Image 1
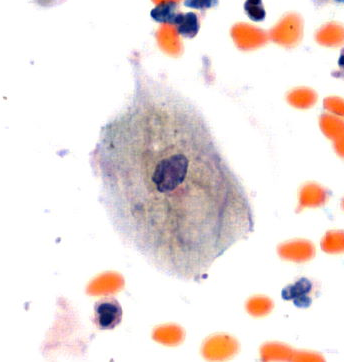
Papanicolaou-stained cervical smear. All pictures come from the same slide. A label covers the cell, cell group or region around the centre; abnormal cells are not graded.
Read as normal, NILM.
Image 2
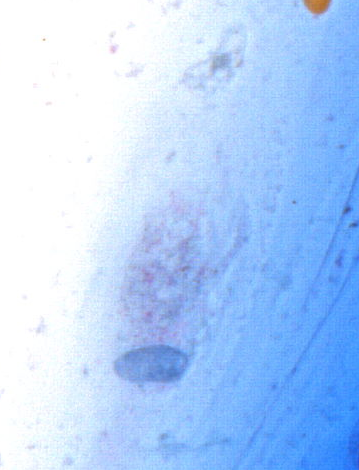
Seen here: not suitable for evaluation.
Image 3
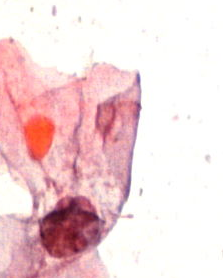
Read as epithelial cell abnormality.
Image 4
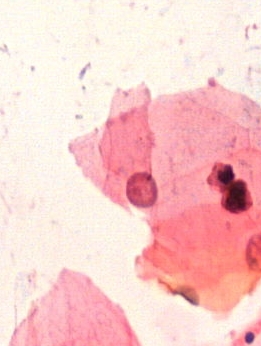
Interpretation: normal, NILM.
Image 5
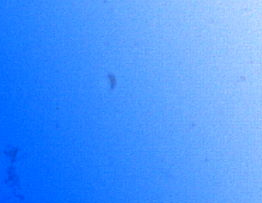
Seen here: not suitable for evaluation.
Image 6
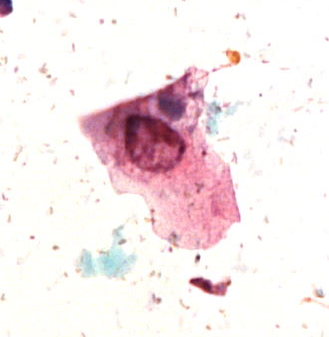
Epithelial cell abnormality.
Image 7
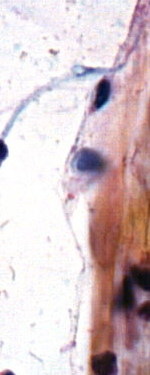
Interpretation: not suitable for evaluation.
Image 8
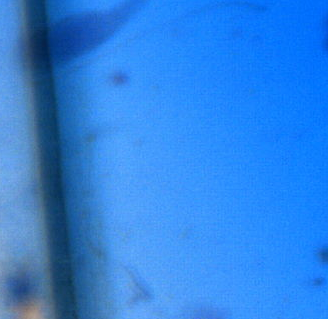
Not suitable for evaluation.